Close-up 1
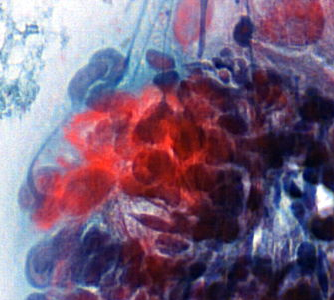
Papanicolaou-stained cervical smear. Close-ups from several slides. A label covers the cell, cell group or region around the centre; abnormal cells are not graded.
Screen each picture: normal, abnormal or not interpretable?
Seen here: abnormal epithelial cells.
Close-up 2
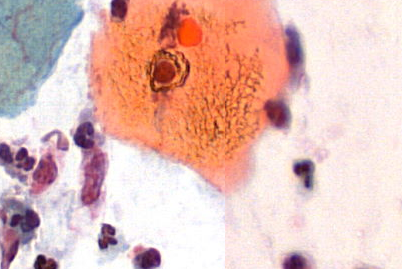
Interpretation: negative for intraepithelial lesion or malignancy (NILM).
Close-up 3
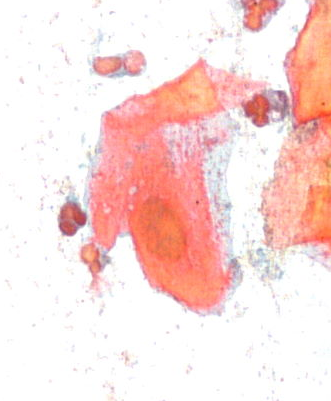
Not suitable for evaluation.